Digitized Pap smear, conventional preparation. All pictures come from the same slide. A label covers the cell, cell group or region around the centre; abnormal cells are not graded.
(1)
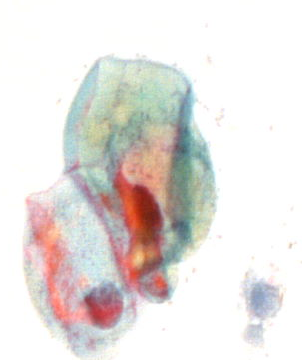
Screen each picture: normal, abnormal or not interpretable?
Interpretation: normal cells (NILM).
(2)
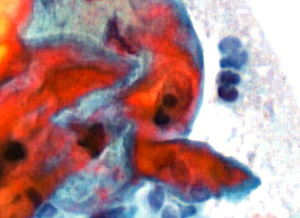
Classified as not interpretable.
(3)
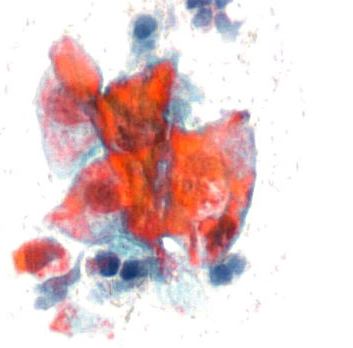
Seen here: abnormal epithelial cells.
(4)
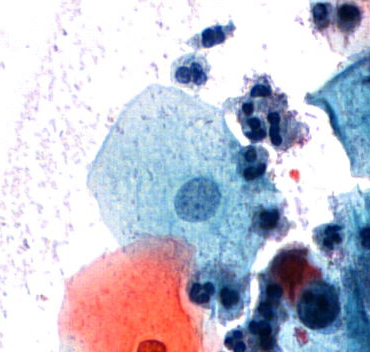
Abnormal epithelial cells.
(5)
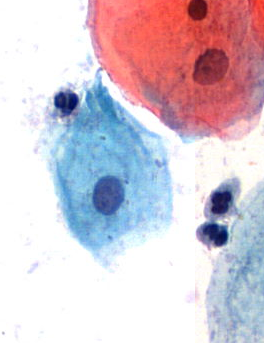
Seen here: normal cells (NILM).
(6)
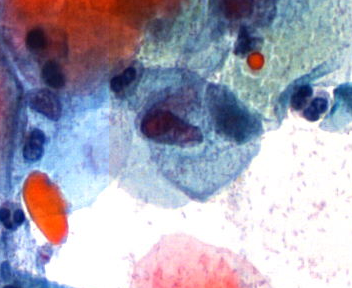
Seen here: abnormal epithelial cells.